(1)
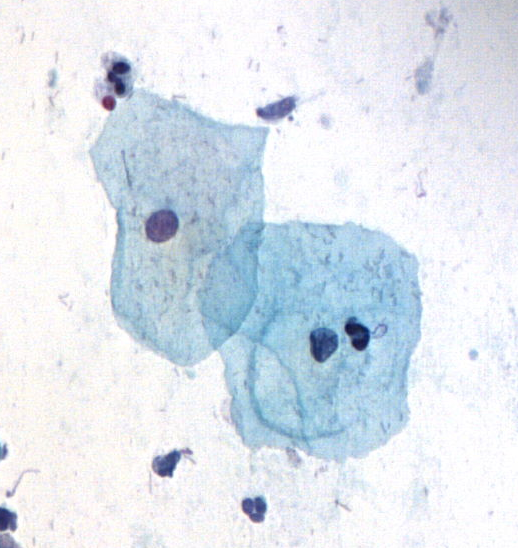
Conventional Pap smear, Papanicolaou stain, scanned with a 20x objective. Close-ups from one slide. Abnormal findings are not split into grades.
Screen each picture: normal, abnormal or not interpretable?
Classified as no epithelial abnormality (NILM).
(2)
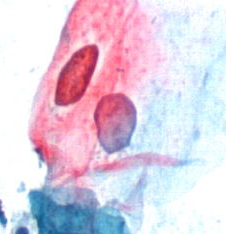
Classified as epithelial cell abnormality.
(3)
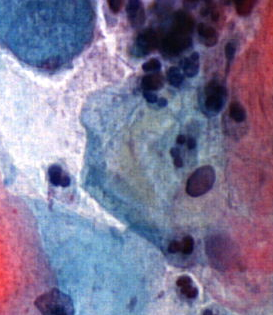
No epithelial abnormality (NILM).
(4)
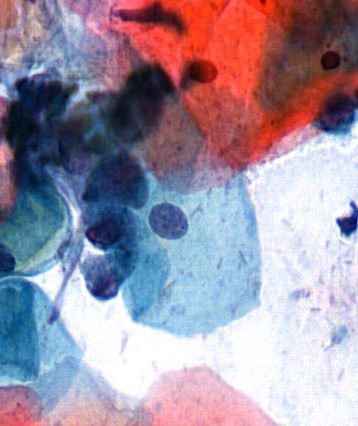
No epithelial abnormality (NILM).
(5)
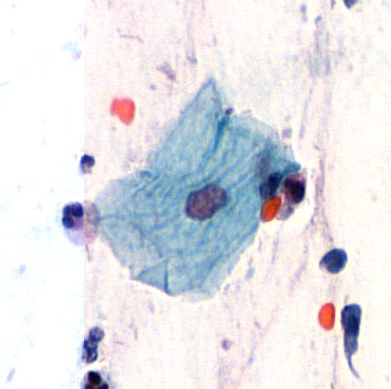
Read as no epithelial abnormality (NILM).